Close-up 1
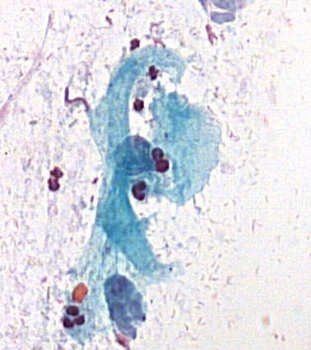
Papanicolaou-stained cervical smear.
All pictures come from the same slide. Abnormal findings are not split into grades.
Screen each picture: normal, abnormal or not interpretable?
Interpretation: unsuitable for assessment.
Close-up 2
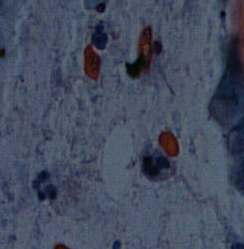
Read as unsuitable for assessment.
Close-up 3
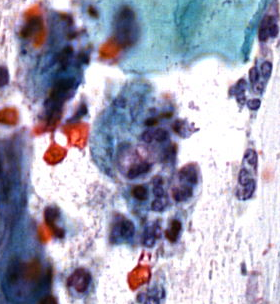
Unsuitable for assessment.
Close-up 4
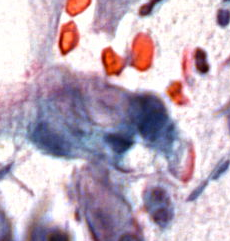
Read as unsuitable for assessment.
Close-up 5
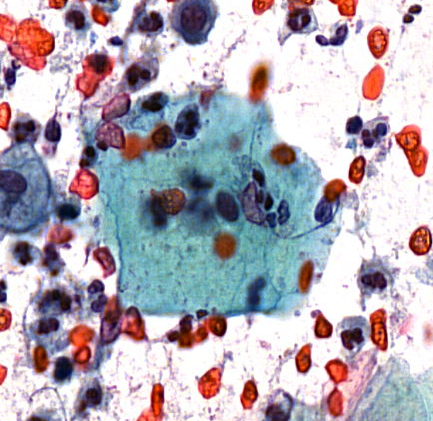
Interpretation: negative for intraepithelial lesion or malignancy (NILM).